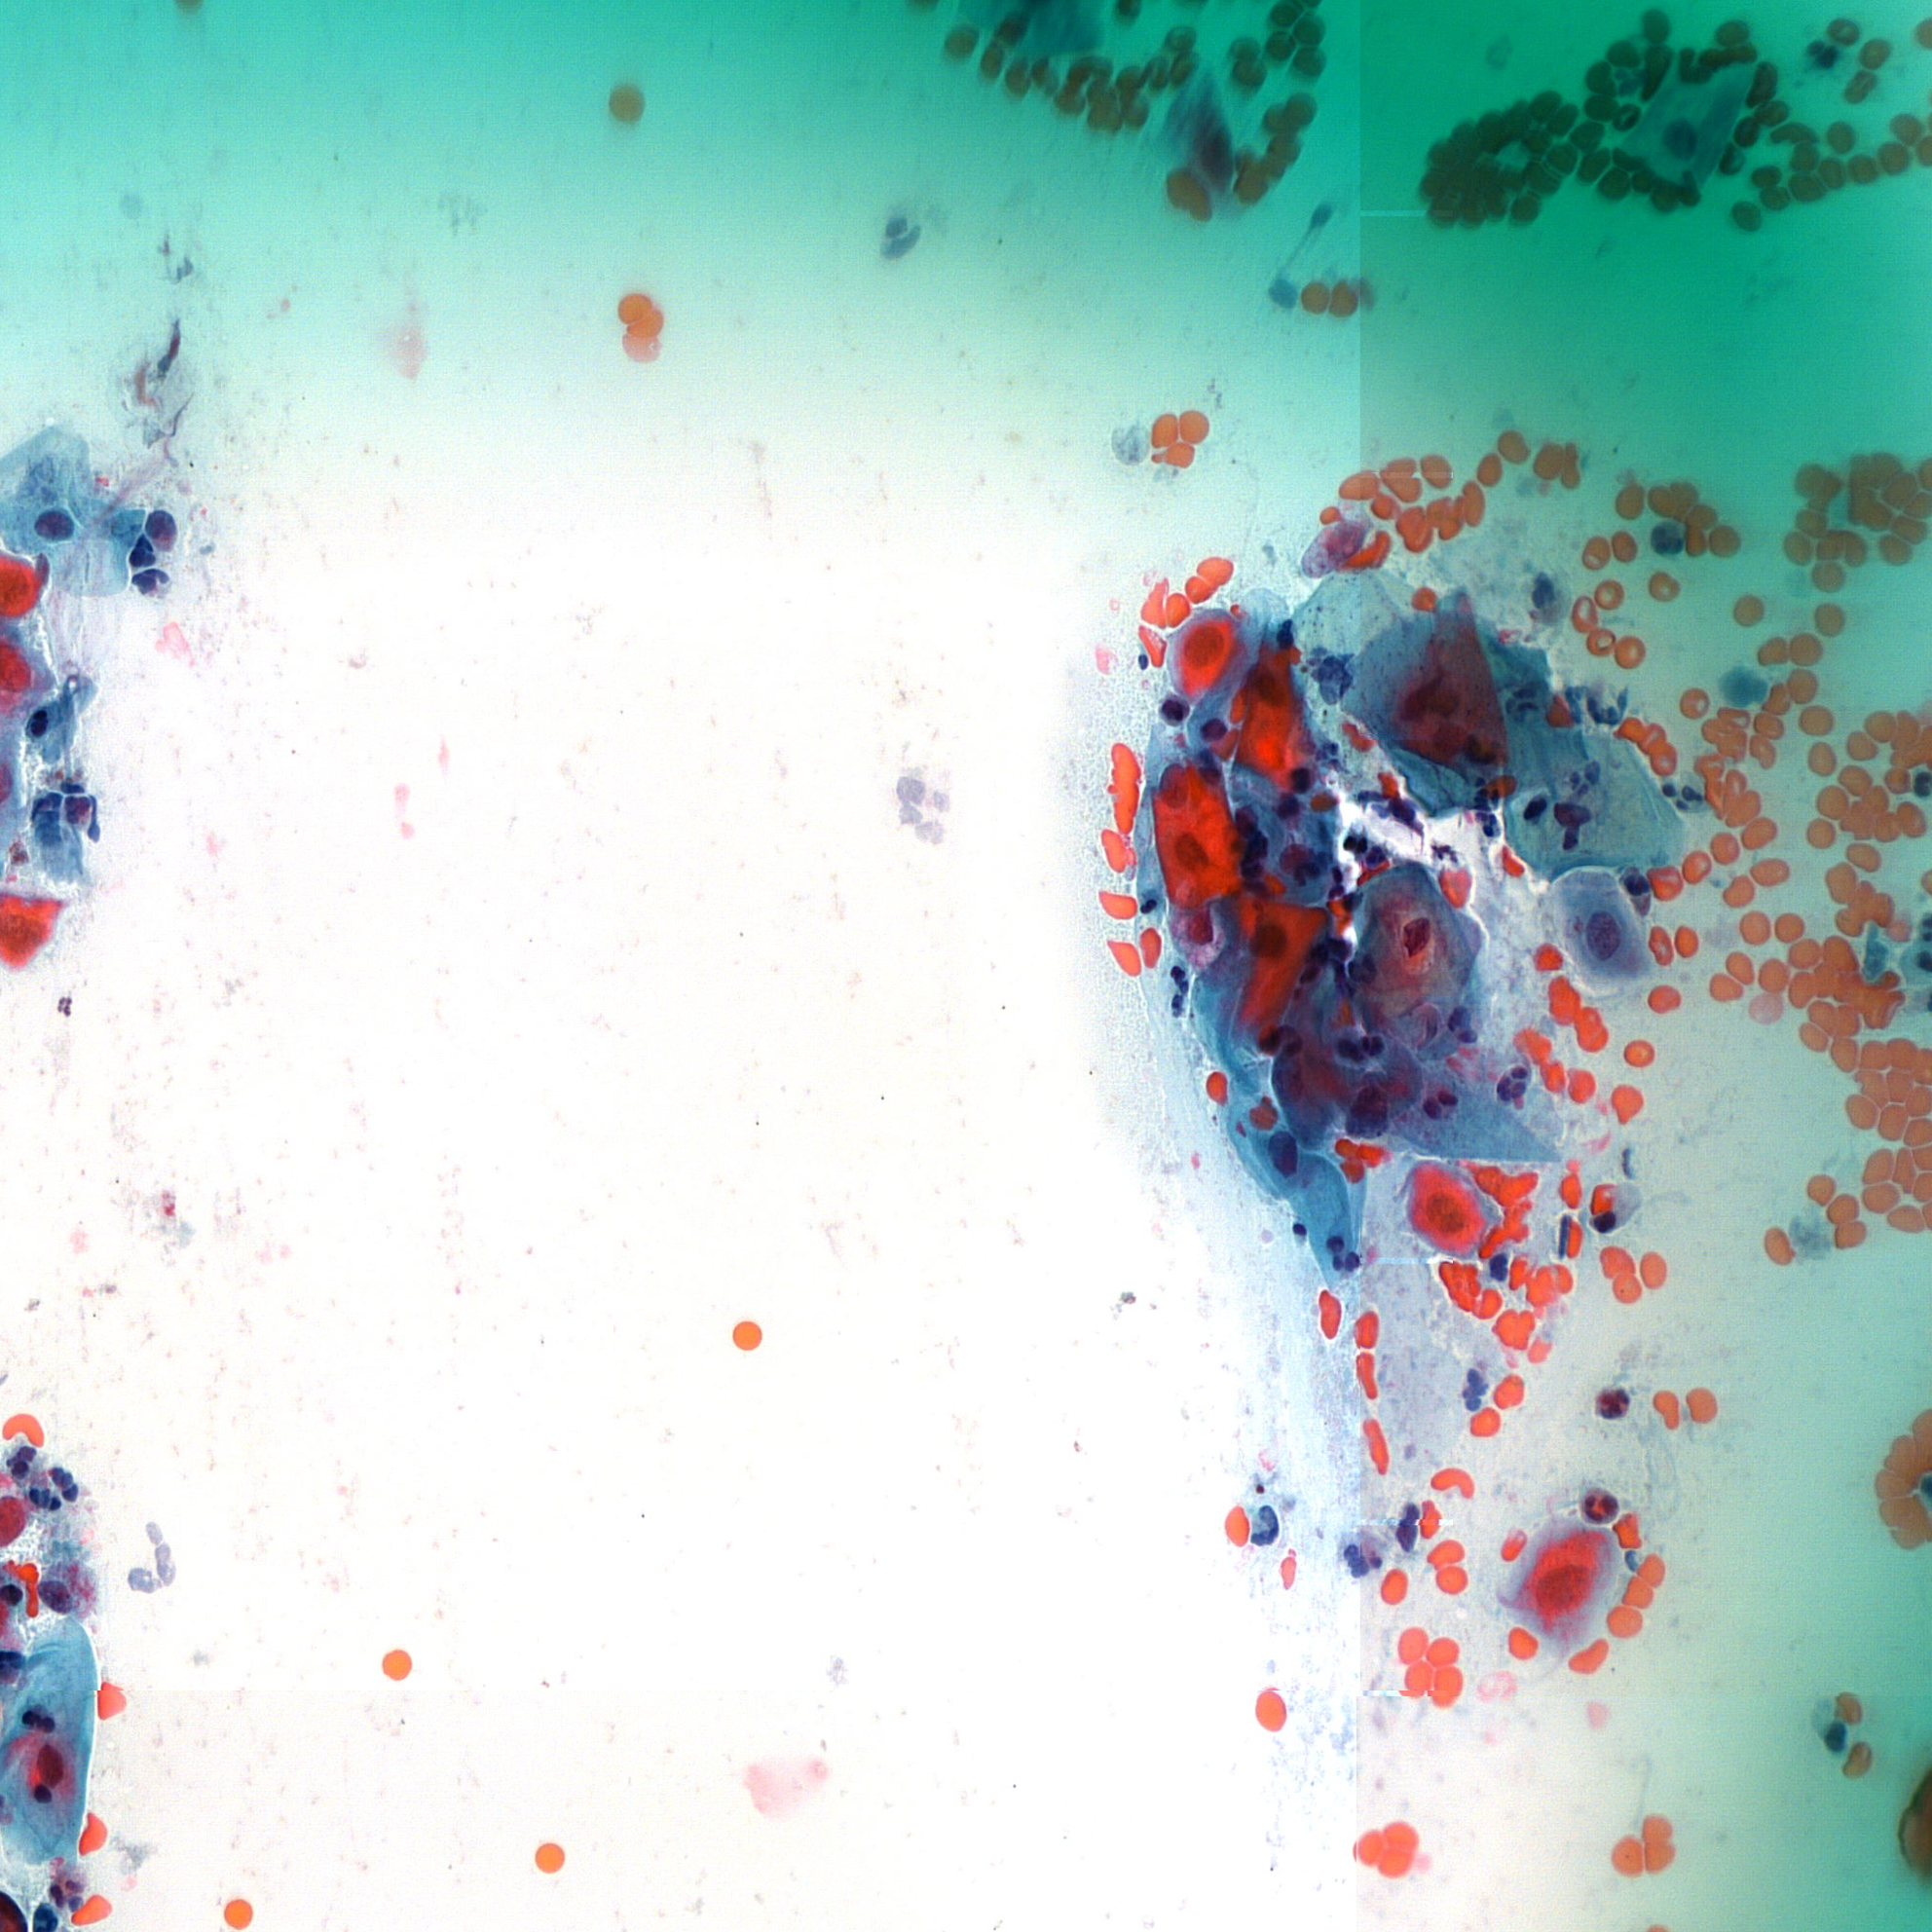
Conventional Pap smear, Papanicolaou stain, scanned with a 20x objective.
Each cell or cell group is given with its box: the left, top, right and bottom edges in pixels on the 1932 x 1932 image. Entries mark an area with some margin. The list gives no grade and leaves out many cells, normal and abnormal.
Epithelial cell abnormality: left=1316, top=1005, right=1670, bottom=1268; left=1156, top=1037, right=1458, bottom=1335